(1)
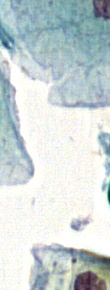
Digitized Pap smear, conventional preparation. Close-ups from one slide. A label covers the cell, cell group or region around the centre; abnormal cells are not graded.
Not interpretable.
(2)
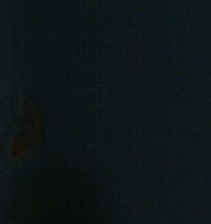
Not interpretable.
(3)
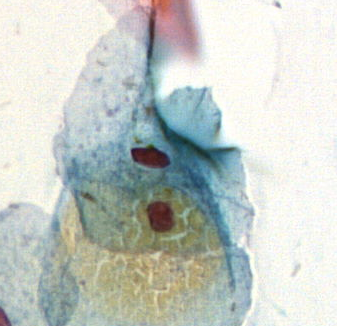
Interpretation: no epithelial abnormality (NILM).
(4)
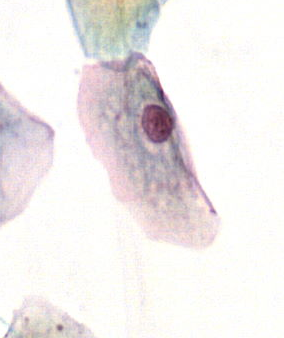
Seen here: no epithelial abnormality (NILM).
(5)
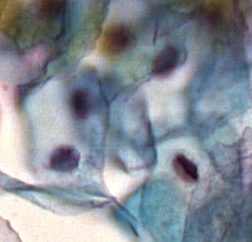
Classified as not interpretable.